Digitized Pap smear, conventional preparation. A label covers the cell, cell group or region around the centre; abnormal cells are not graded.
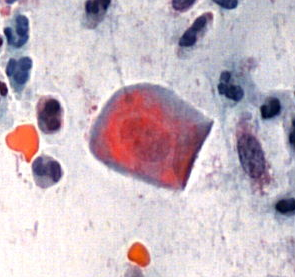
Seen here: abnormal epithelial cells.